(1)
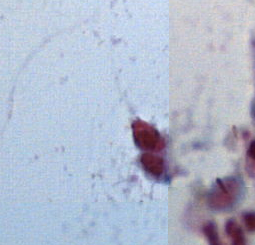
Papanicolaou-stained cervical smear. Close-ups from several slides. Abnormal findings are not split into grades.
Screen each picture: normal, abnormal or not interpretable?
Seen here: not suitable for evaluation.
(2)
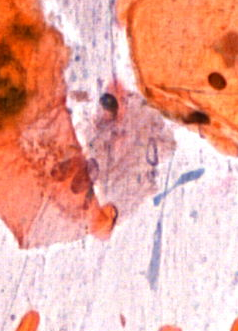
Read as normal, NILM.
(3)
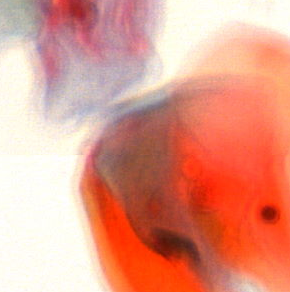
Interpretation: normal, NILM.
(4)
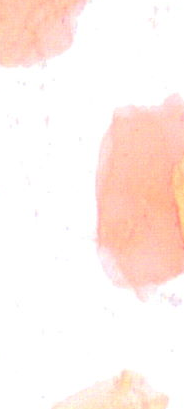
Seen here: not suitable for evaluation.
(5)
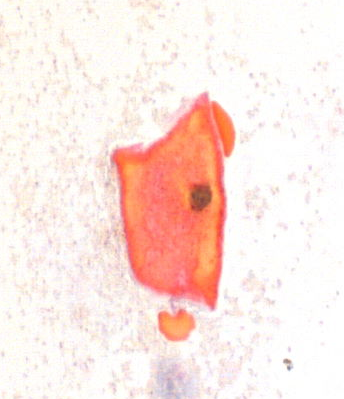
Read as normal, NILM.
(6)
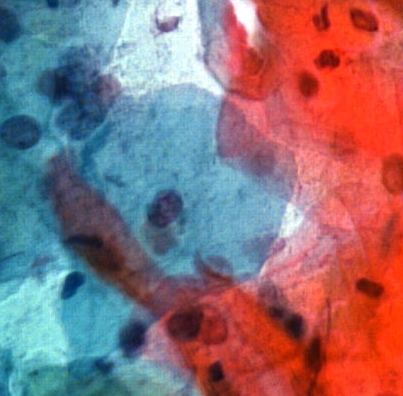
Interpretation: normal, NILM.
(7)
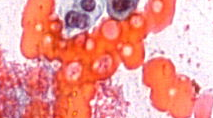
Seen here: not suitable for evaluation.
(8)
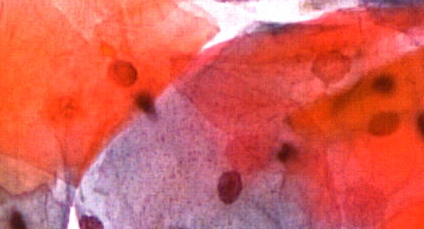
Classified as normal, NILM.